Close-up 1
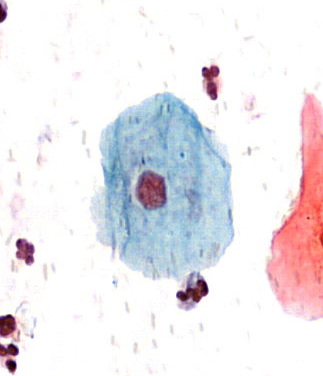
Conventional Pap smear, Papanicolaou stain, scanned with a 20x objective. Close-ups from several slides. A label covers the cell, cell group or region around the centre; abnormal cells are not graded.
Screening result: normal, NILM
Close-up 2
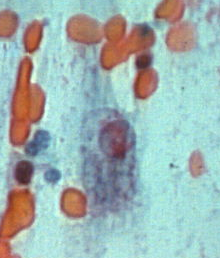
Screening result: normal, NILM
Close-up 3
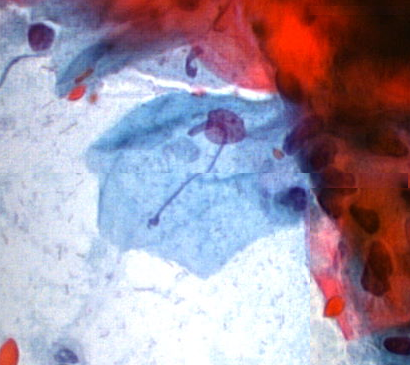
Screening result: normal, NILM
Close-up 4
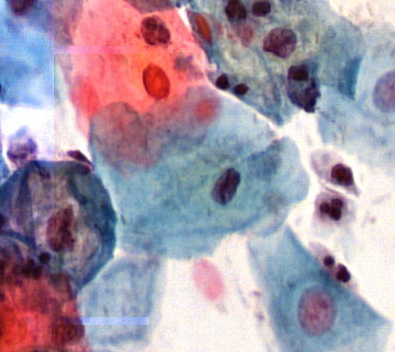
Screening result: normal, NILM
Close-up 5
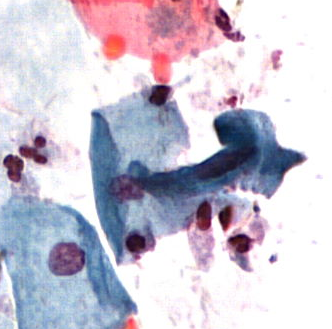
Screening result: normal, NILM